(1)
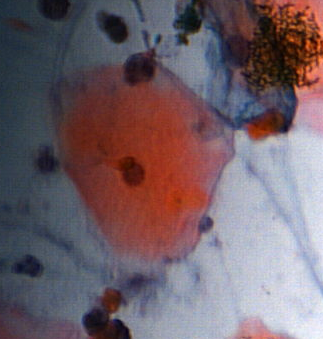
Digitized Pap smear, conventional preparation.
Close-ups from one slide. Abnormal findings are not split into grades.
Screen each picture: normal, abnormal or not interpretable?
Classified as normal, NILM.
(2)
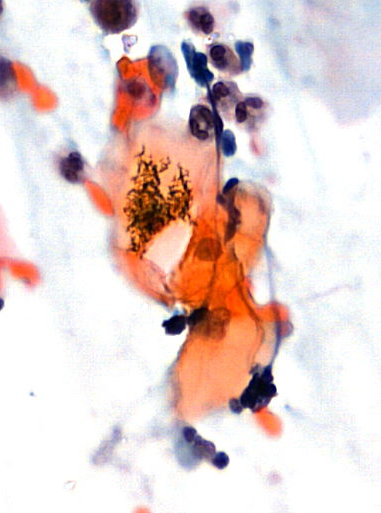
Interpretation: normal, NILM.